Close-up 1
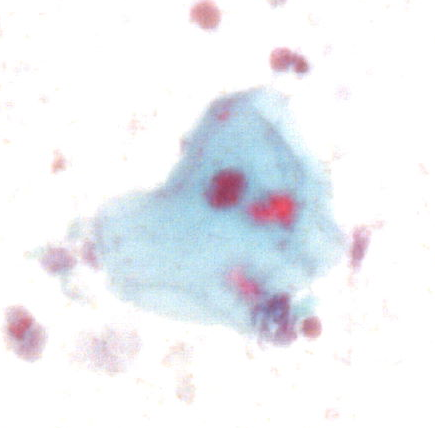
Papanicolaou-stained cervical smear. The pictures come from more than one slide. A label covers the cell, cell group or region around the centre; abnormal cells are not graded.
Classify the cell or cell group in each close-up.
Interpretation: not interpretable.
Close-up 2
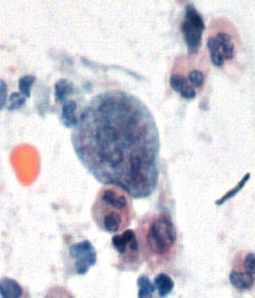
Interpretation: not interpretable.
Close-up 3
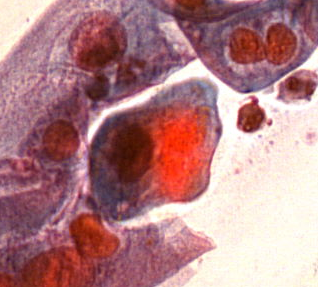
Classified as epithelial cell abnormality.
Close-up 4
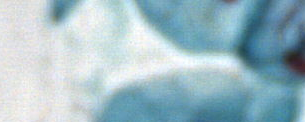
Not interpretable.
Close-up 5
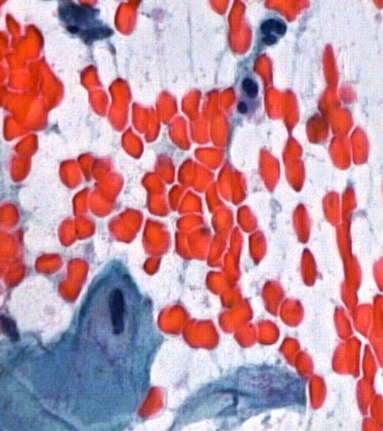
Epithelial cell abnormality.
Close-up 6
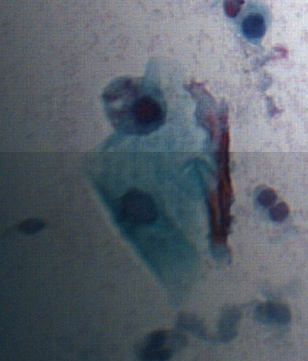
Classified as normal, NILM.